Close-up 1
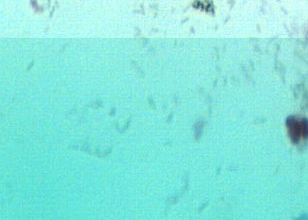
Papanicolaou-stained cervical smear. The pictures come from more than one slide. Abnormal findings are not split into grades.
Classified as unsuitable for assessment.
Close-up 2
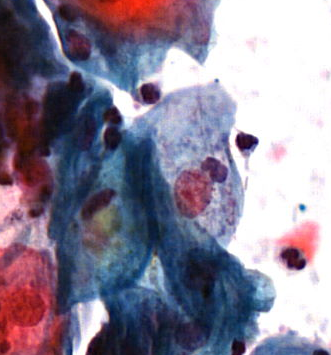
Seen here: abnormal cells (epithelial cell abnormality).
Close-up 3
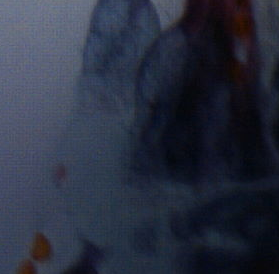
Read as unsuitable for assessment.
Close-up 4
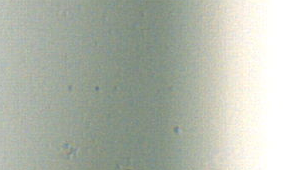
Unsuitable for assessment.
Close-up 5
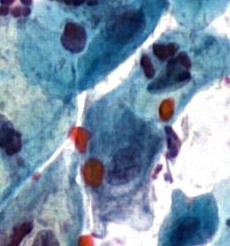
Interpretation: abnormal cells (epithelial cell abnormality).